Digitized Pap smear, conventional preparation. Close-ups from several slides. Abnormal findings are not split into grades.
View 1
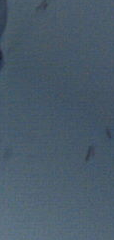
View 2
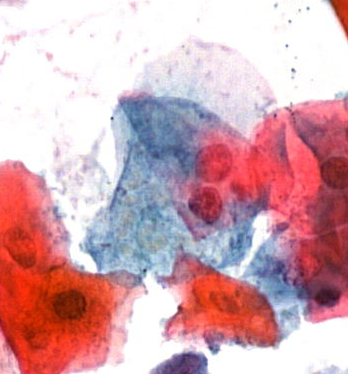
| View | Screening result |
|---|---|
| 1 | unsuitable for assessment |
| 2 | normal cells (NILM) |